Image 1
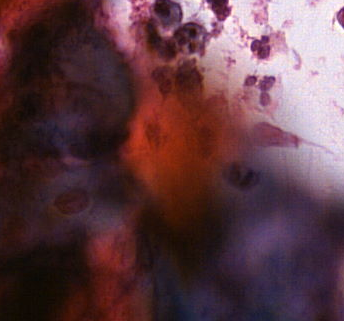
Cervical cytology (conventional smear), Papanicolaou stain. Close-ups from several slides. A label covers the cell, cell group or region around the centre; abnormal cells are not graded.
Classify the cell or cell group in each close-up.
Seen here: not interpretable.
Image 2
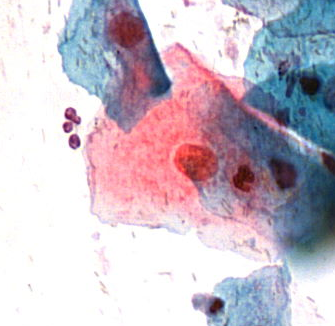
Classified as normal, NILM.
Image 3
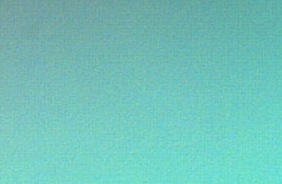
Classified as not interpretable.
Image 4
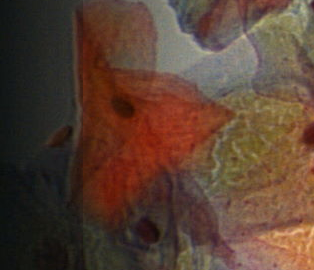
Interpretation: not interpretable.
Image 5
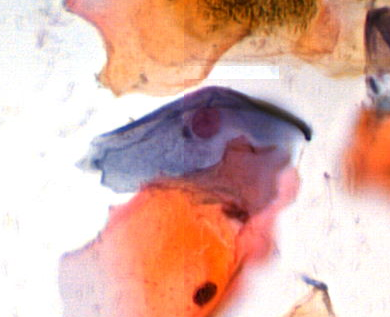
Interpretation: normal, NILM.
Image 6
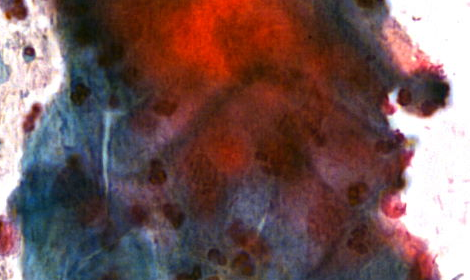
Classified as normal, NILM.
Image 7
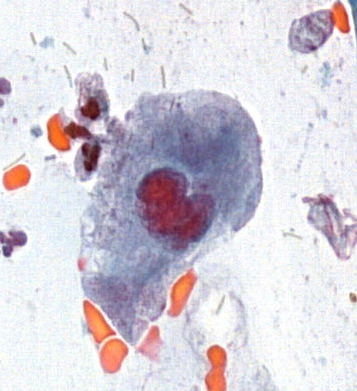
Classified as not interpretable.
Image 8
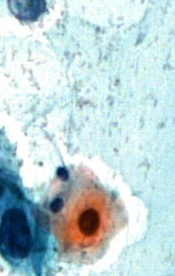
Read as abnormal epithelial cells.